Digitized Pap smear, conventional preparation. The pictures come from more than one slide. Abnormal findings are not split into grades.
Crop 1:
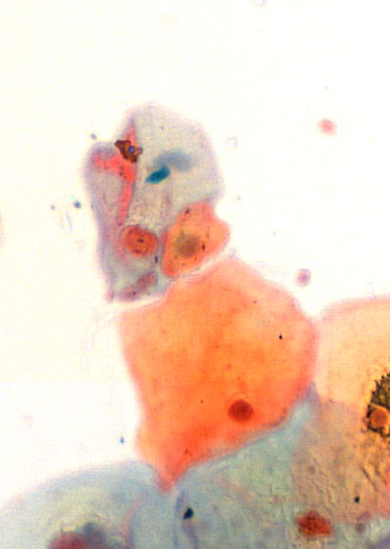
Seen here: unsuitable for assessment.
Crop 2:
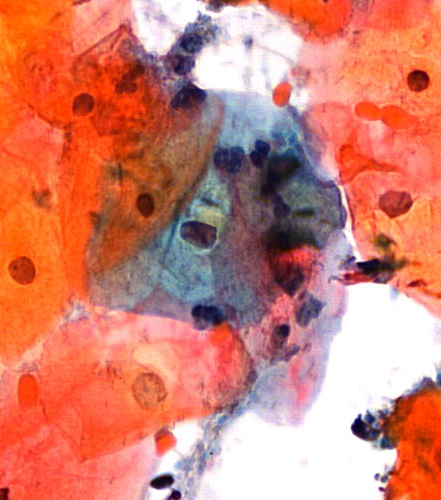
Normal, NILM.